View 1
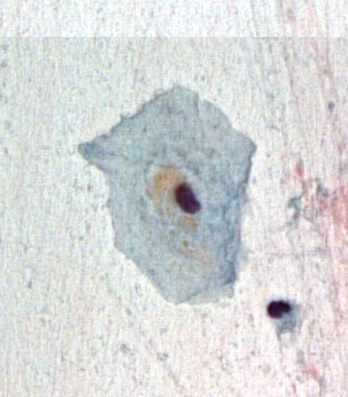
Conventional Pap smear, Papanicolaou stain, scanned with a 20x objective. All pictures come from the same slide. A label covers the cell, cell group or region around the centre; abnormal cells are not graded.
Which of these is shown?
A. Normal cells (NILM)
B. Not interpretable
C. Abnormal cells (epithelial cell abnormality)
A. Normal cells (NILM)
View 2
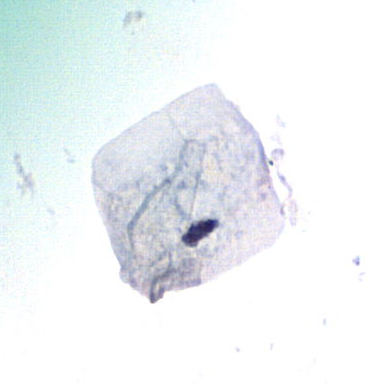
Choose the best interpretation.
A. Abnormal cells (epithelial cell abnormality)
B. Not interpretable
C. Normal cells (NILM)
C. Normal cells (NILM)
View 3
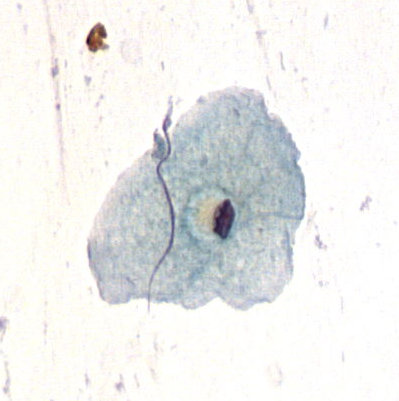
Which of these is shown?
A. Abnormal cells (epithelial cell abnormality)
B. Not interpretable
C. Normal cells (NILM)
C. Normal cells (NILM)